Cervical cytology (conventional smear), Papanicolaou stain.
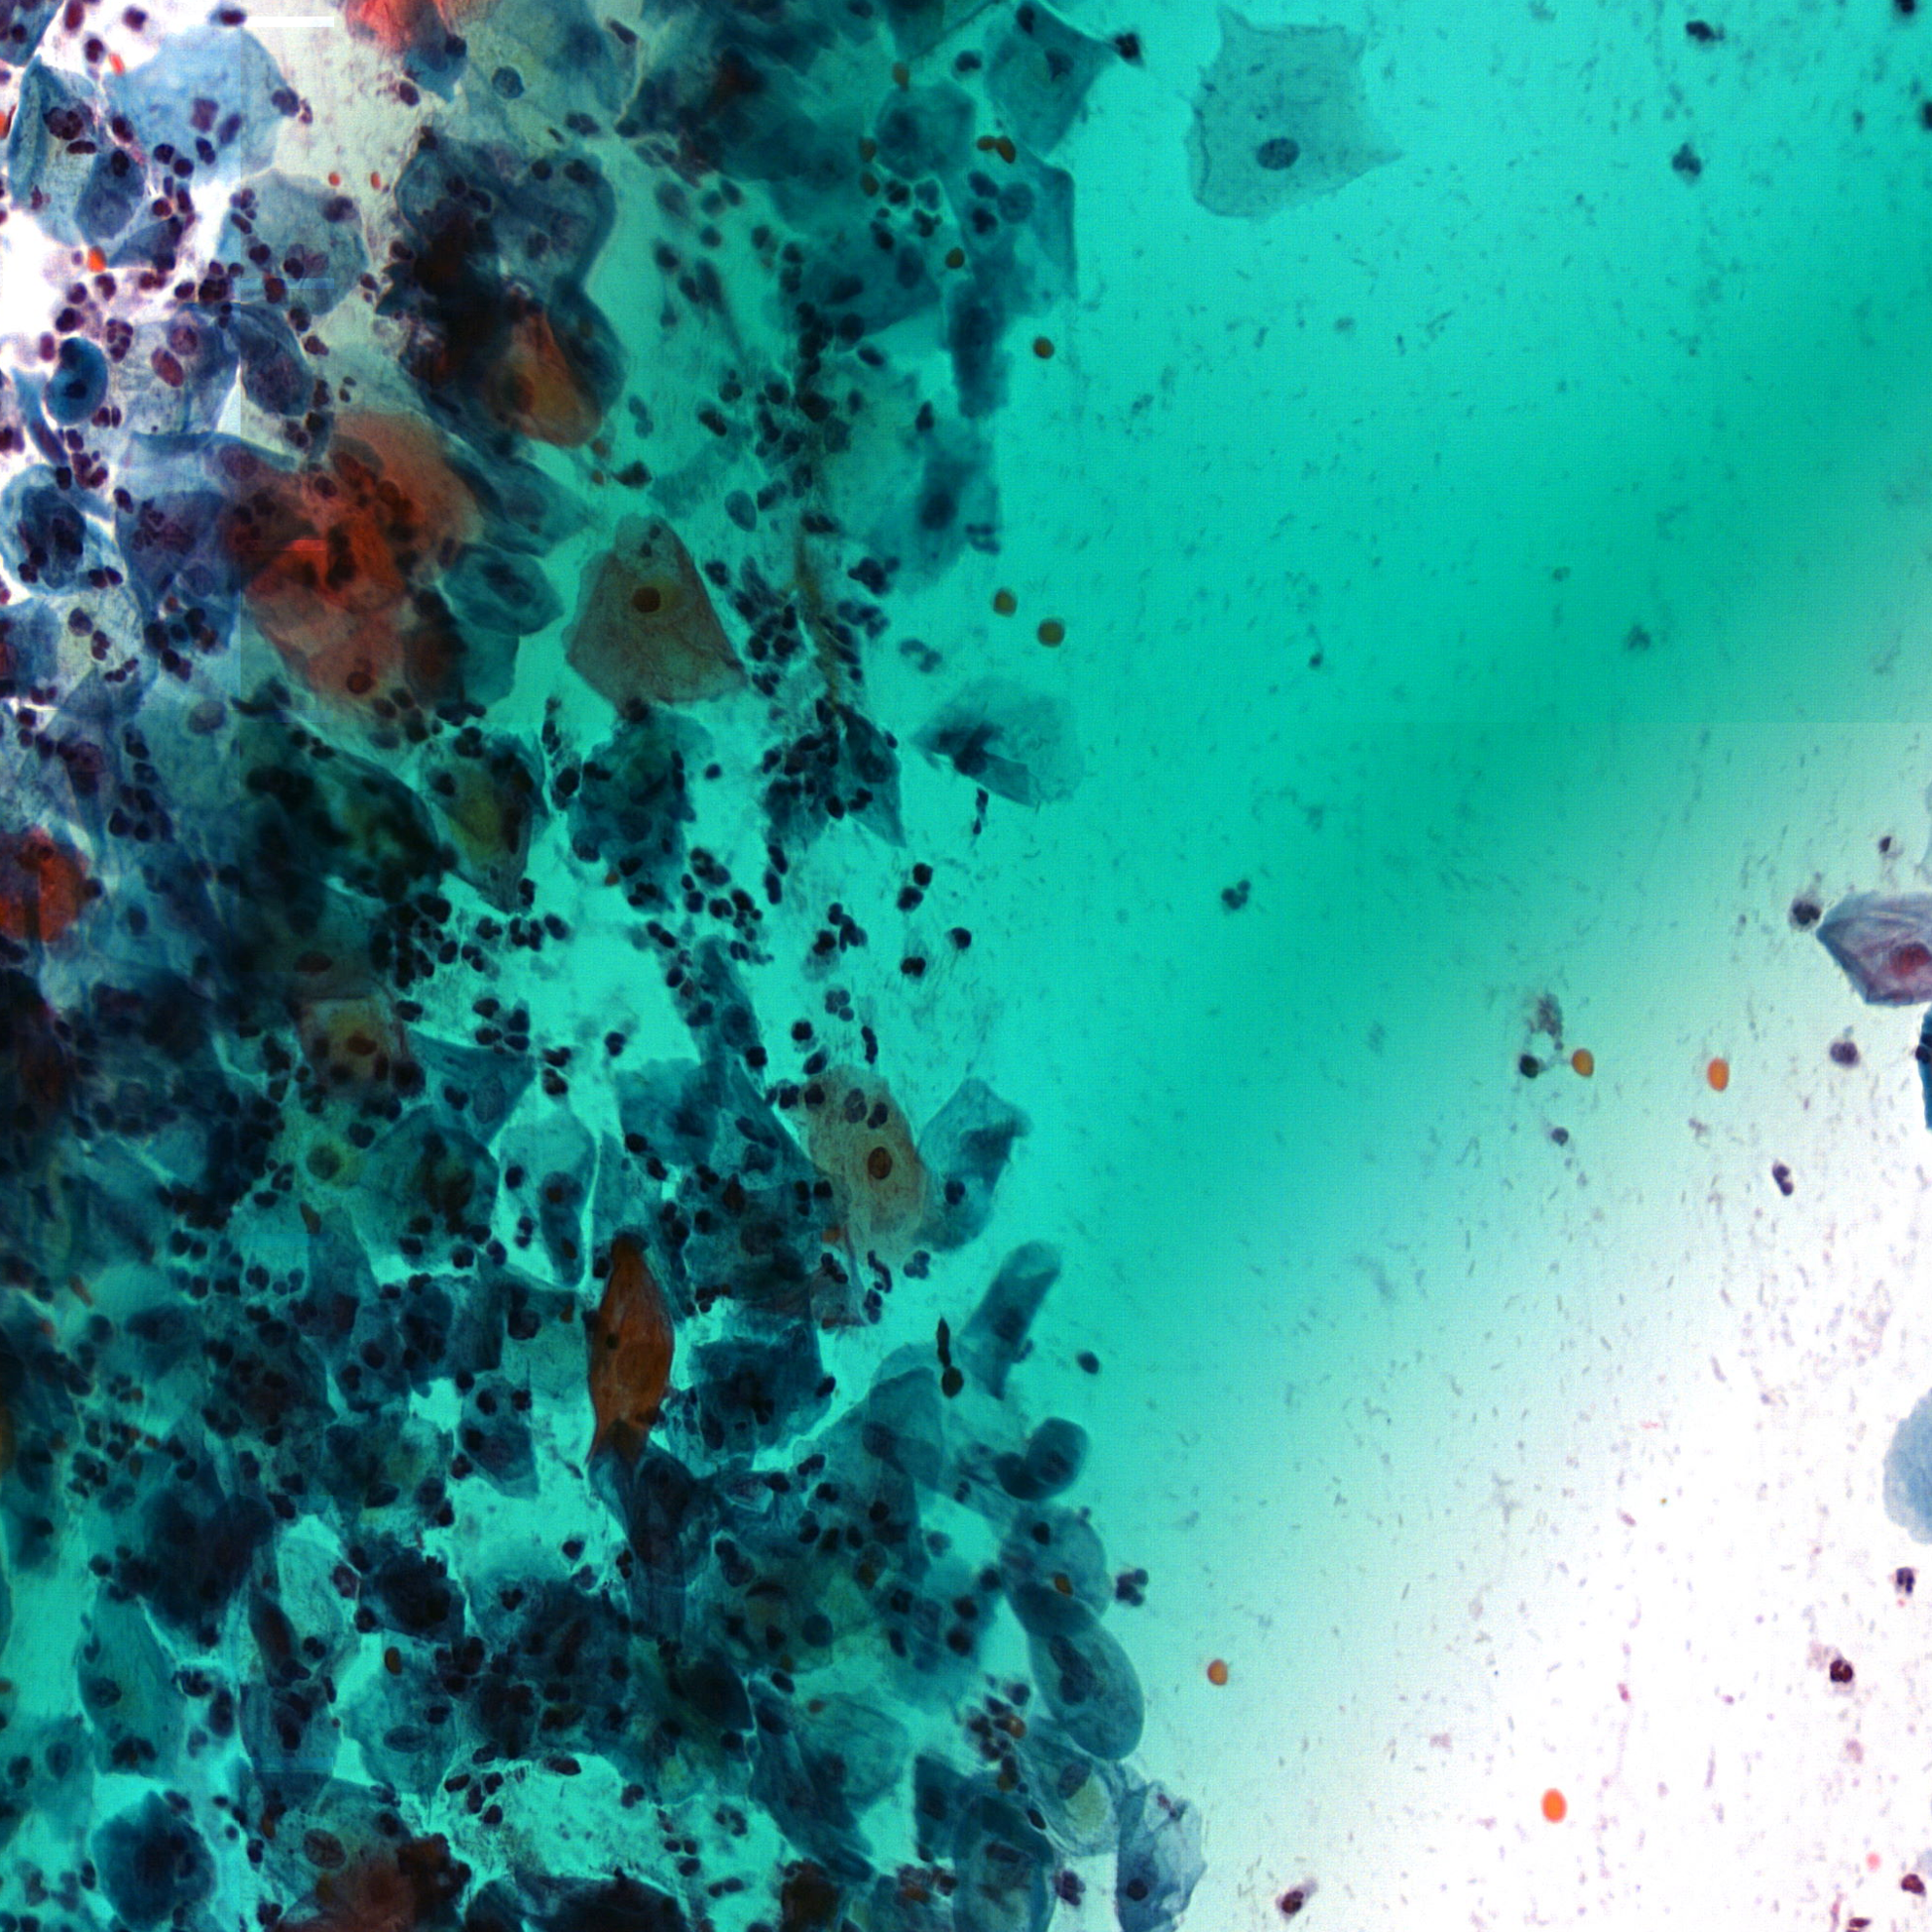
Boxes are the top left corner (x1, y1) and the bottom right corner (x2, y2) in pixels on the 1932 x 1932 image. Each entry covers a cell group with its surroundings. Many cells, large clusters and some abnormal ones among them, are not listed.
- x1=574, y1=1208, x2=819, y2=1474: abnormal epithelial cells